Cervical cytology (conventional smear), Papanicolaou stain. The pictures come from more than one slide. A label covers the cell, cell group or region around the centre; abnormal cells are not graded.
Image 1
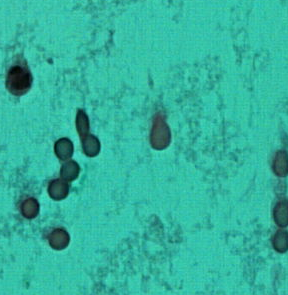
{"screening_result": "not interpretable"}
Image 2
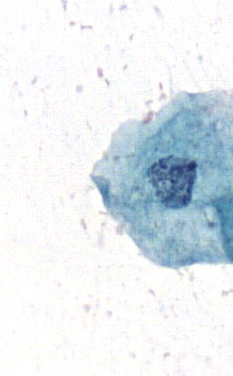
{"screening_result": "abnormal cells (epithelial cell abnormality)"}
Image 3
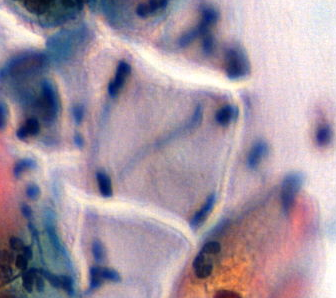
{"screening_result": "not interpretable"}
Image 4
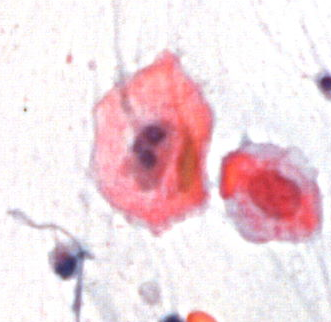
{"screening_result": "abnormal cells (epithelial cell abnormality)"}
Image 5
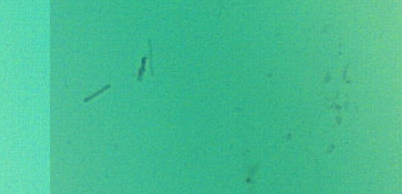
{"screening_result": "not interpretable"}
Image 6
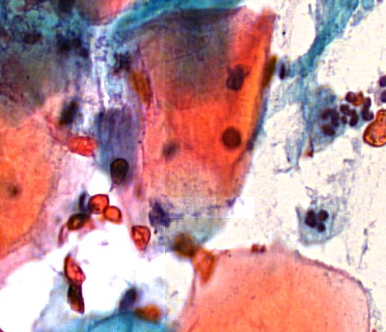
{"screening_result": "normal cells (NILM)"}